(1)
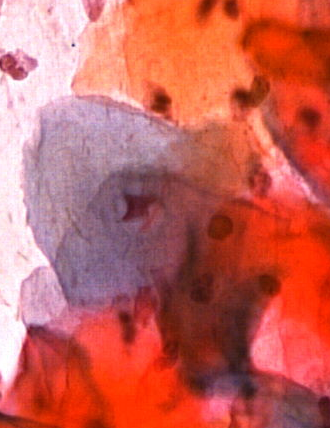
Digitized Pap smear, conventional preparation.
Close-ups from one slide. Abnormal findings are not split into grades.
Interpretation: negative for intraepithelial lesion or malignancy (NILM).
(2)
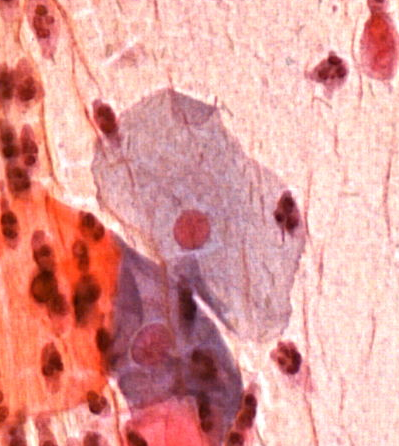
Interpretation: negative for intraepithelial lesion or malignancy (NILM).
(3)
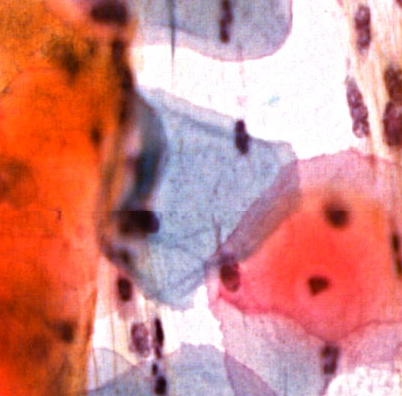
Seen here: not interpretable.
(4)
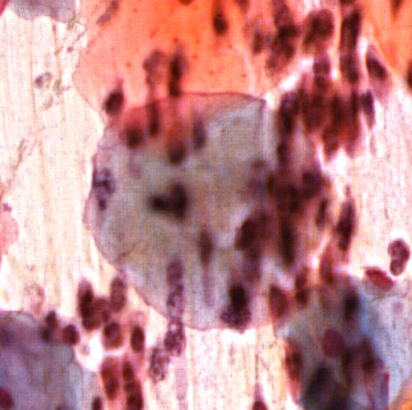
Not interpretable.
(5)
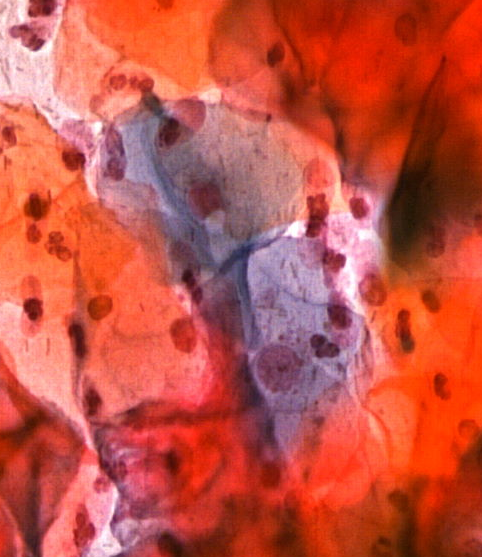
Classified as negative for intraepithelial lesion or malignancy (NILM).
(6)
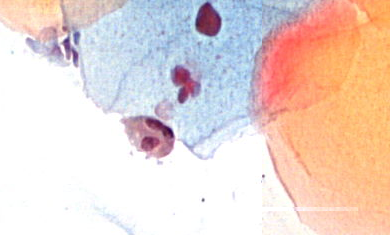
Interpretation: not interpretable.
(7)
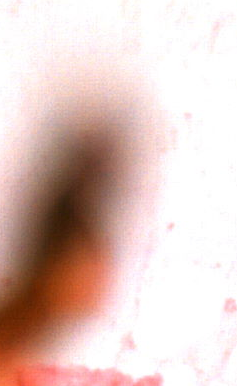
Not interpretable.
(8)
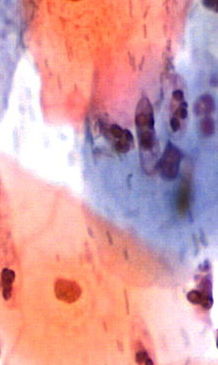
Interpretation: negative for intraepithelial lesion or malignancy (NILM).